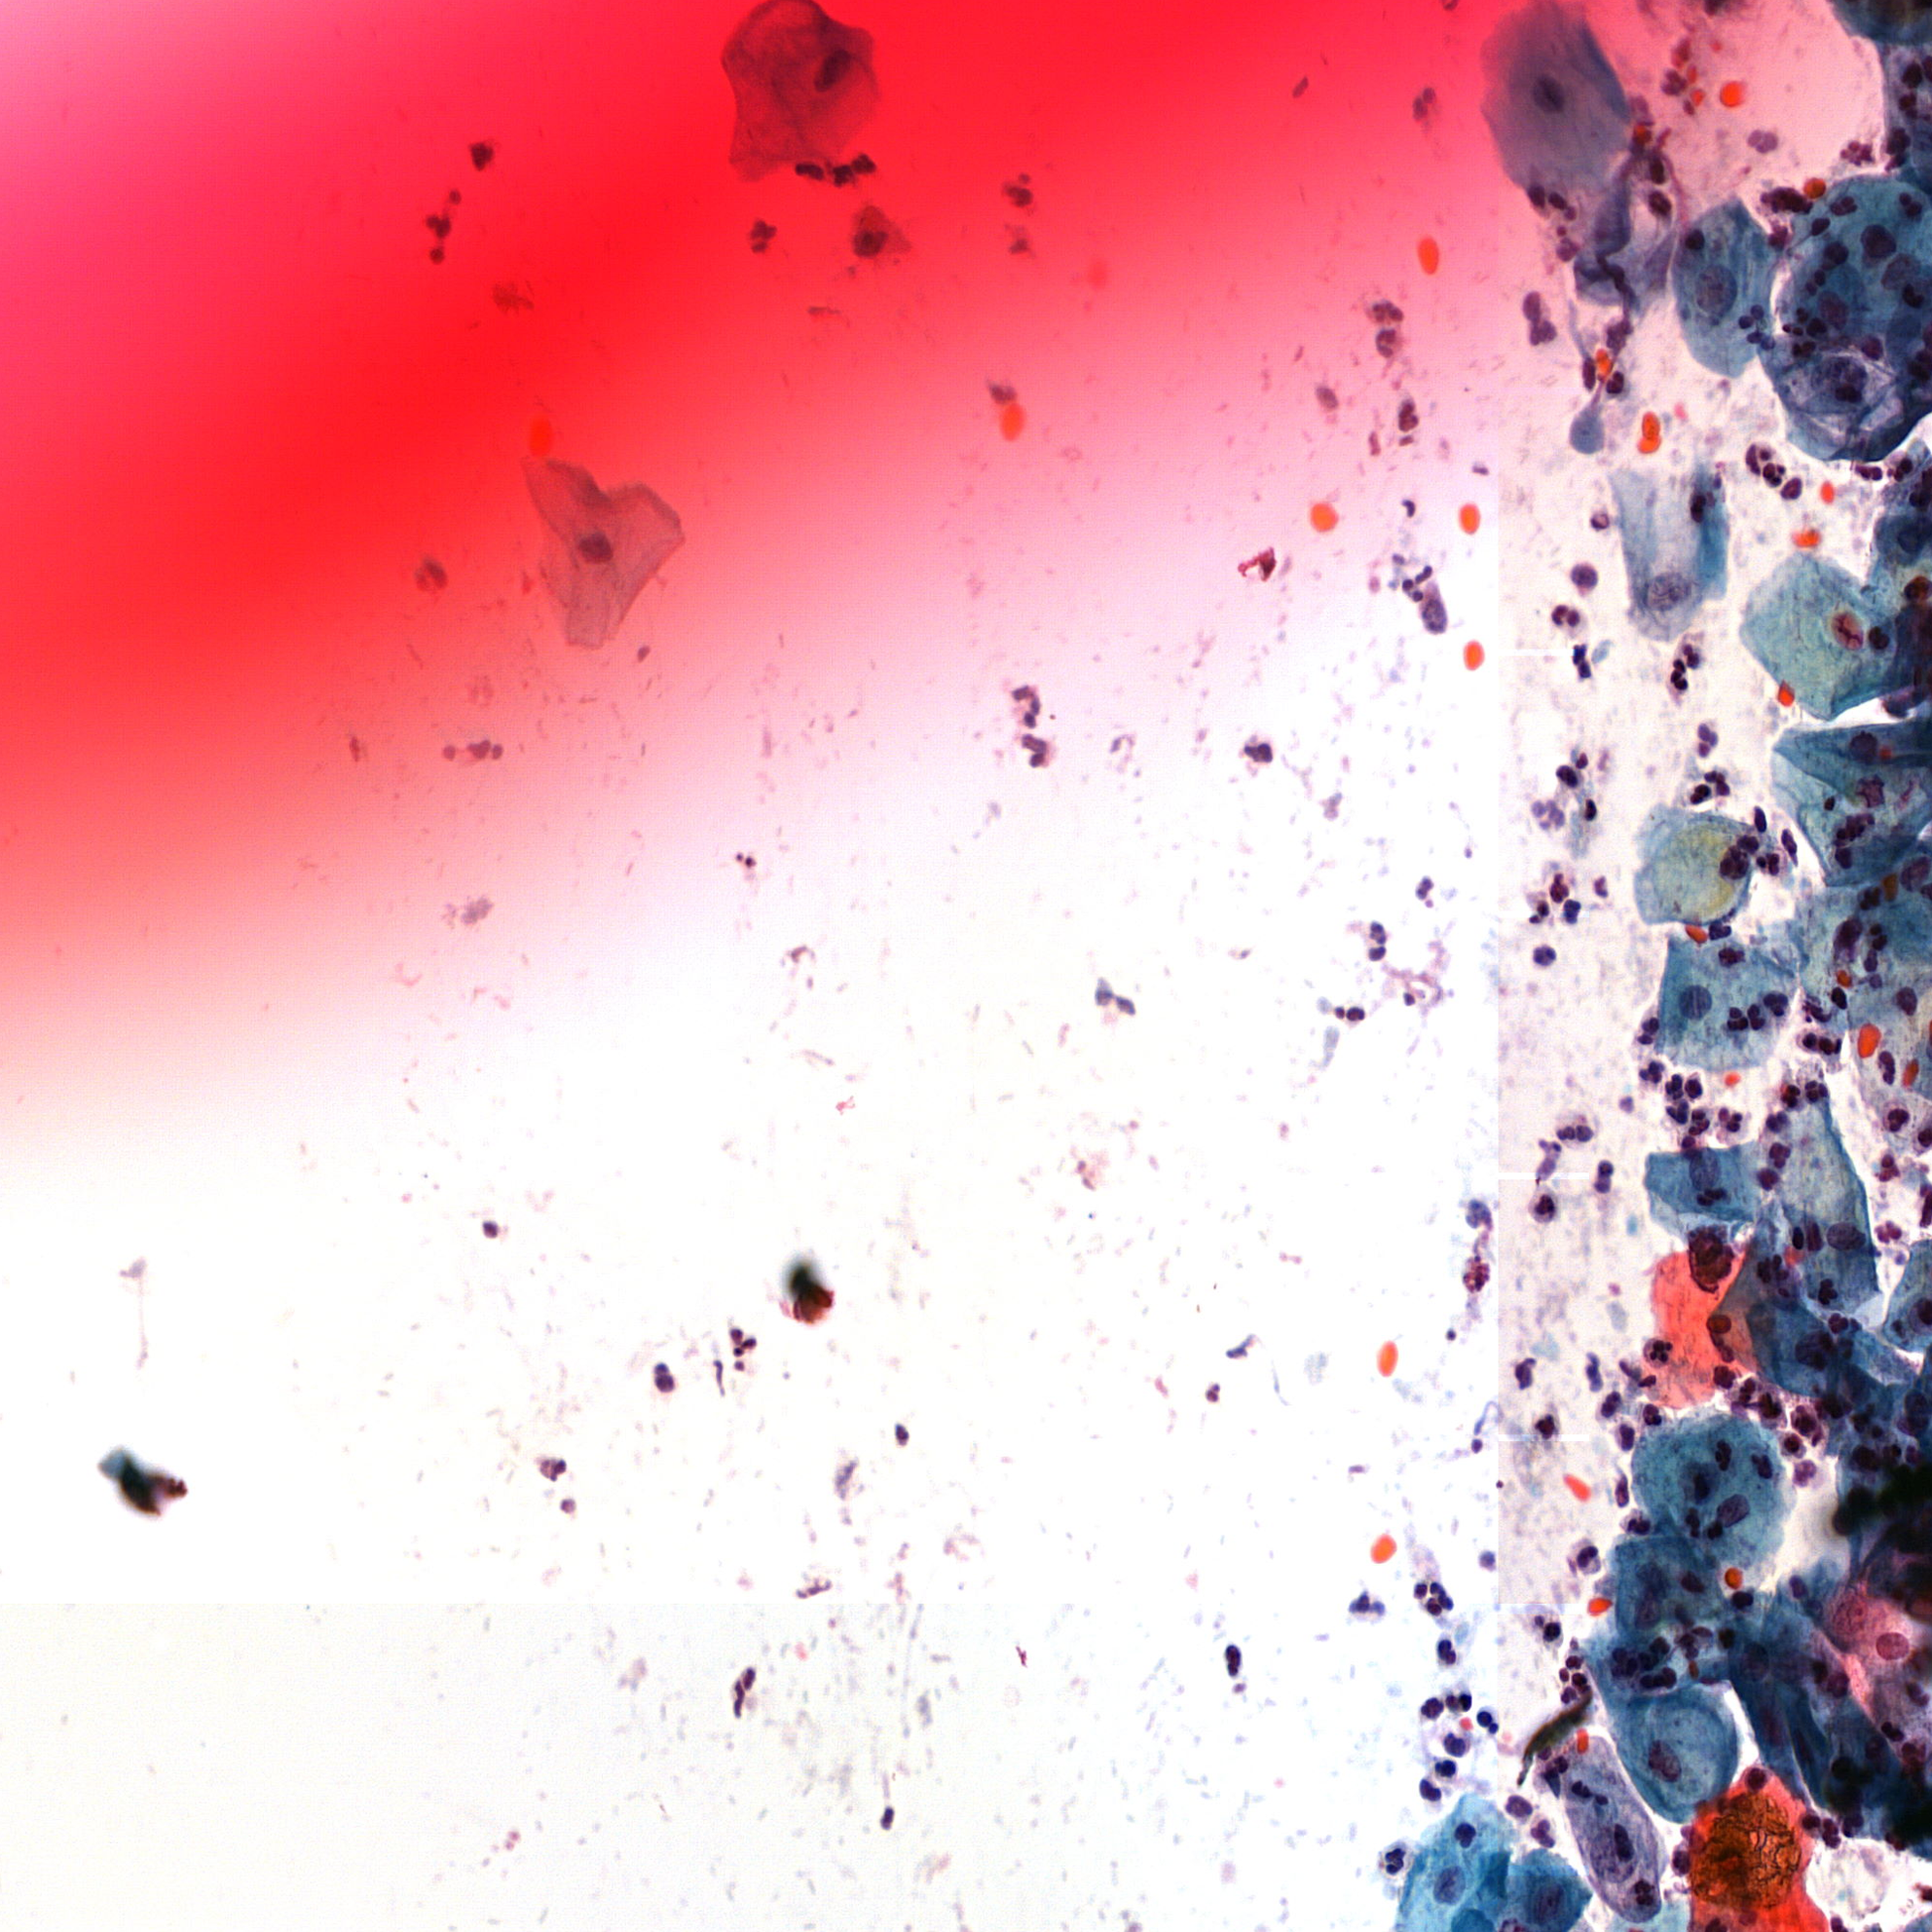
Cervical cytology (conventional smear), Papanicolaou stain.
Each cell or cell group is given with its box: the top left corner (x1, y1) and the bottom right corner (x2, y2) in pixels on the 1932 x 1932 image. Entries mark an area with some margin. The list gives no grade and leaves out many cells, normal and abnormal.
Epithelial cell abnormality: x1=1308, y1=1712, x2=1673, y2=1932
Negative for intraepithelial lesion or malignancy (NILM): x1=1546, y1=721, x2=1848, y2=1018